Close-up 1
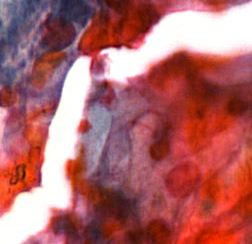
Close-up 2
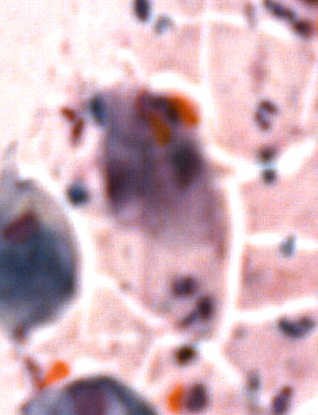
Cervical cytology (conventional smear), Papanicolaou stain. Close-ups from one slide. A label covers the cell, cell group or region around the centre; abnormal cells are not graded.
Close-up 1: unsuitable for assessment
Close-up 2: unsuitable for assessment